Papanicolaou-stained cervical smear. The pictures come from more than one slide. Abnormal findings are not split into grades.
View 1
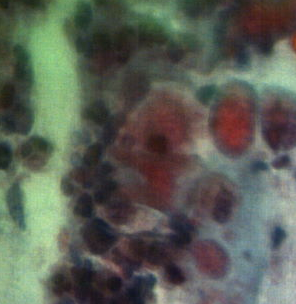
Read as not interpretable.
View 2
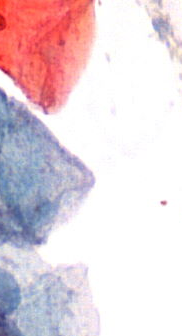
Classified as not interpretable.
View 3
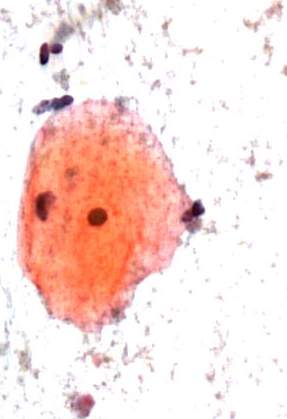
Interpretation: normal, NILM.
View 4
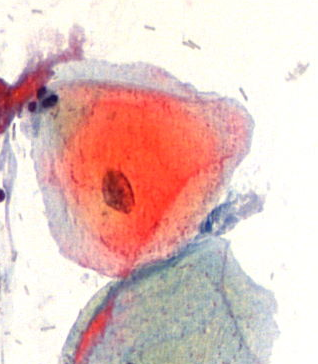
Seen here: normal, NILM.
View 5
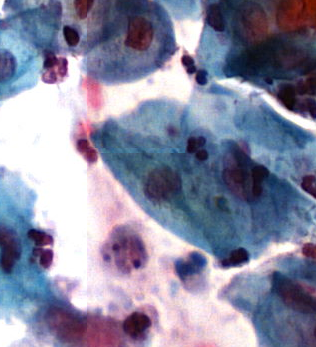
Classified as epithelial cell abnormality.
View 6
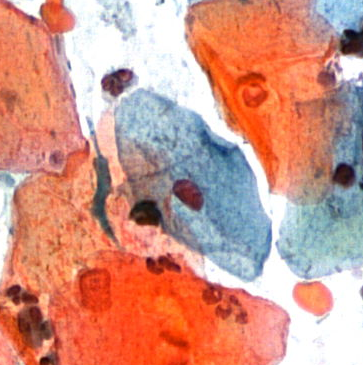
Seen here: normal, NILM.